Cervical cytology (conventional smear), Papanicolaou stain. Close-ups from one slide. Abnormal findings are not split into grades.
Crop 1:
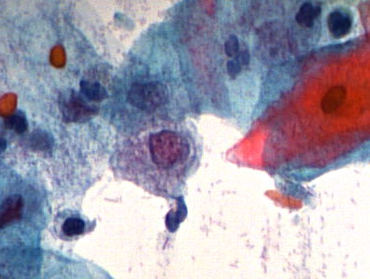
{"screening_result": "normal cells (NILM)"}
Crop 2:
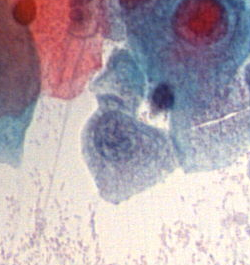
{"screening_result": "normal cells (NILM)"}
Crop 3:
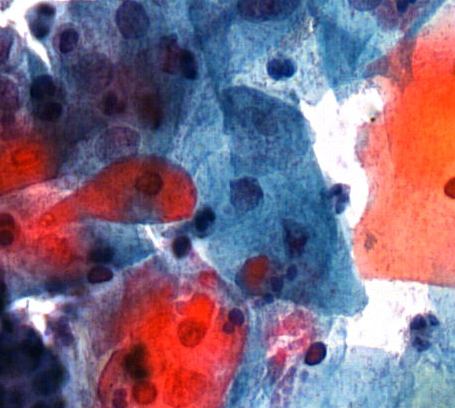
{"screening_result": "normal cells (NILM)"}
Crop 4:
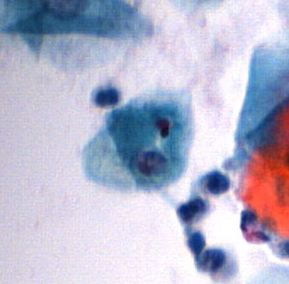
{"screening_result": "normal cells (NILM)"}
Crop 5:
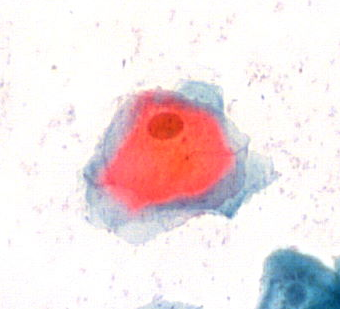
{"screening_result": "normal cells (NILM)"}